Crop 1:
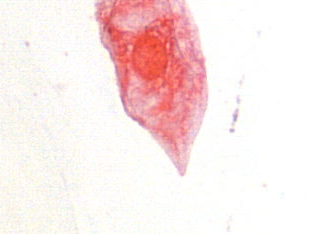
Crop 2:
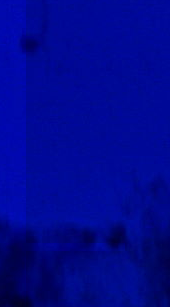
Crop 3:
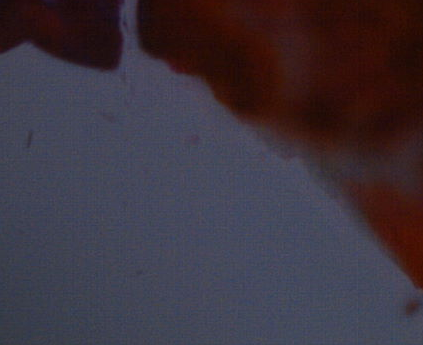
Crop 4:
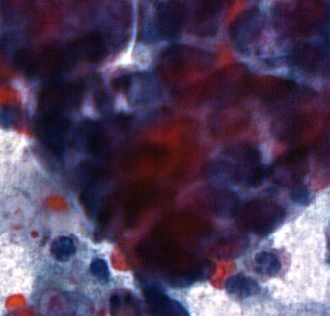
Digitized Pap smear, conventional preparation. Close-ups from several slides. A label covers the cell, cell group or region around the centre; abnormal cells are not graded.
{"crop_1": "not interpretable", "crop_2": "not interpretable", "crop_3": "not interpretable", "crop_4": "abnormal cells (epithelial cell abnormality)"}